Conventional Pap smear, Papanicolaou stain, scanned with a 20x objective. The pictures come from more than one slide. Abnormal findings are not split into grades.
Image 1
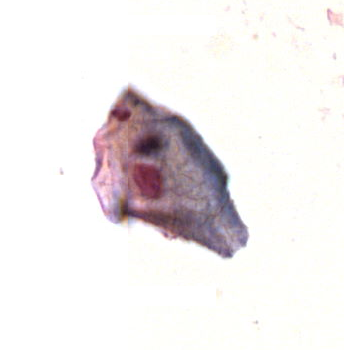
{"screening_result": "normal cells (NILM)"}
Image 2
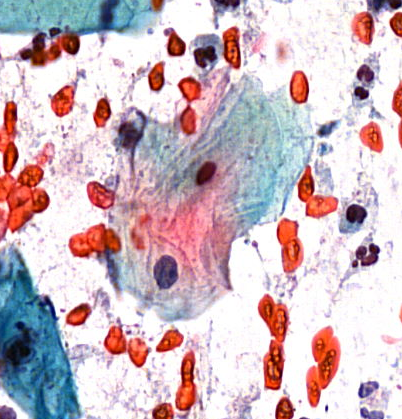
{"screening_result": "normal cells (NILM)"}
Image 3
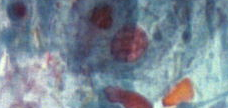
{"screening_result": "not interpretable"}
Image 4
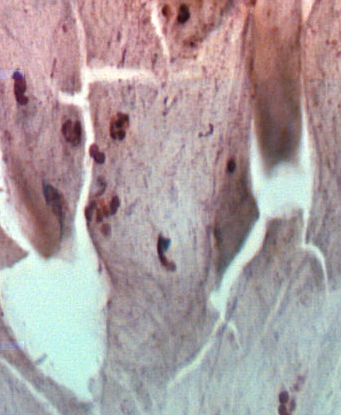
{"screening_result": "not interpretable"}